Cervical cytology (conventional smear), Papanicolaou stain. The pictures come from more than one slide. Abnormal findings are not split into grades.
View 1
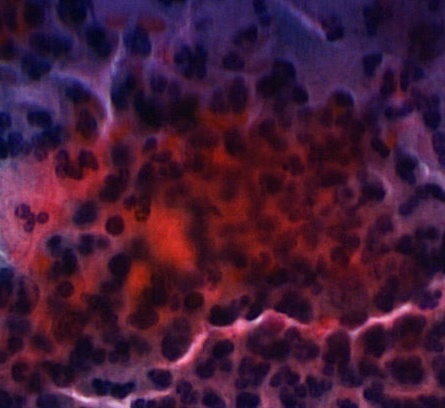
Read as not suitable for evaluation.
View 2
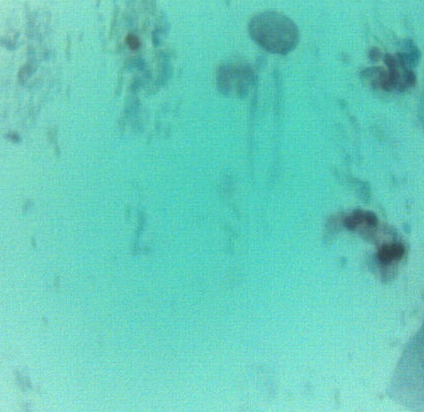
Read as not suitable for evaluation.
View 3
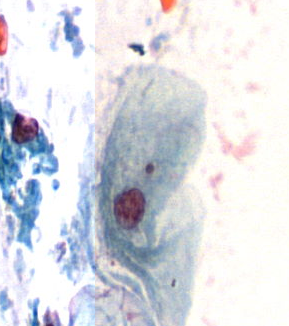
Seen here: normal, NILM.
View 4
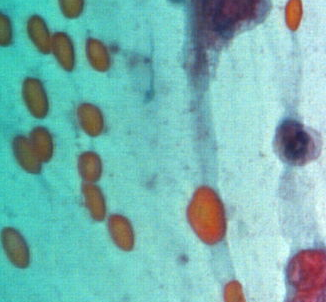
Classified as not suitable for evaluation.
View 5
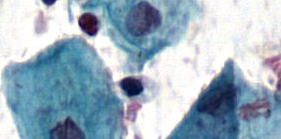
Seen here: abnormal epithelial cells.